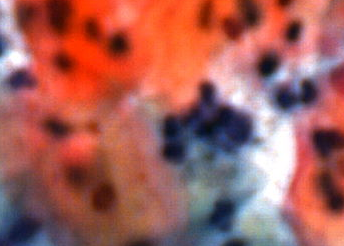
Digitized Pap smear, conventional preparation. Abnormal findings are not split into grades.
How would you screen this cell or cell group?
Read as not interpretable.